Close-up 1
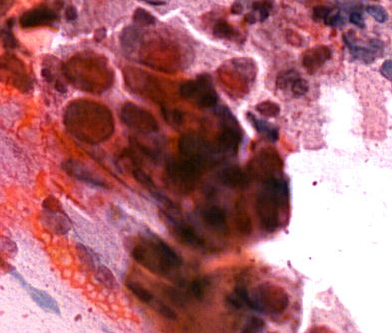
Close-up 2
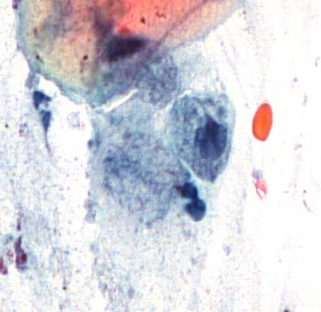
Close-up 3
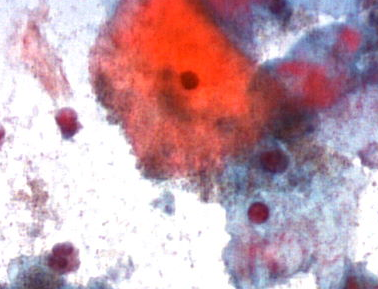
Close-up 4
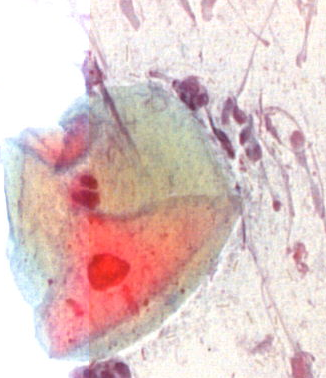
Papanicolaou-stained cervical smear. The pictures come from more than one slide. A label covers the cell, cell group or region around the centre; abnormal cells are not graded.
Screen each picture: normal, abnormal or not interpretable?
Close-up 1: not interpretable
Close-up 2: abnormal cells (epithelial cell abnormality)
Close-up 3: normal, NILM
Close-up 4: abnormal cells (epithelial cell abnormality)